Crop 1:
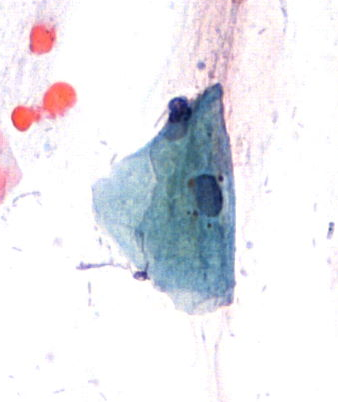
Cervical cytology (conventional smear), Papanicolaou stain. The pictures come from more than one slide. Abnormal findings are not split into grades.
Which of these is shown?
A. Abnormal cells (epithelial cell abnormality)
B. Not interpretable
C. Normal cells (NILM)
C. Normal cells (NILM)
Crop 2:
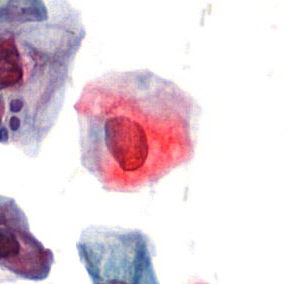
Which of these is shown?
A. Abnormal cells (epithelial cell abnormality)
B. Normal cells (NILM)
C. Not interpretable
A. Abnormal cells (epithelial cell abnormality)
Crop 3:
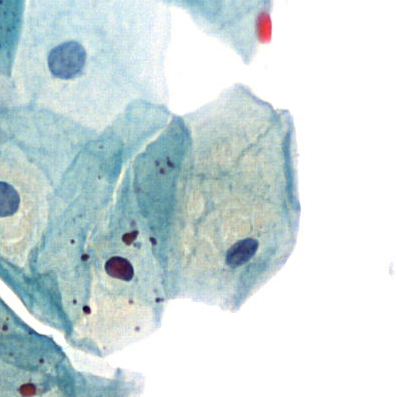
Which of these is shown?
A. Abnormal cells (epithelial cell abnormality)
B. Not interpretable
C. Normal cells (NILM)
C. Normal cells (NILM)